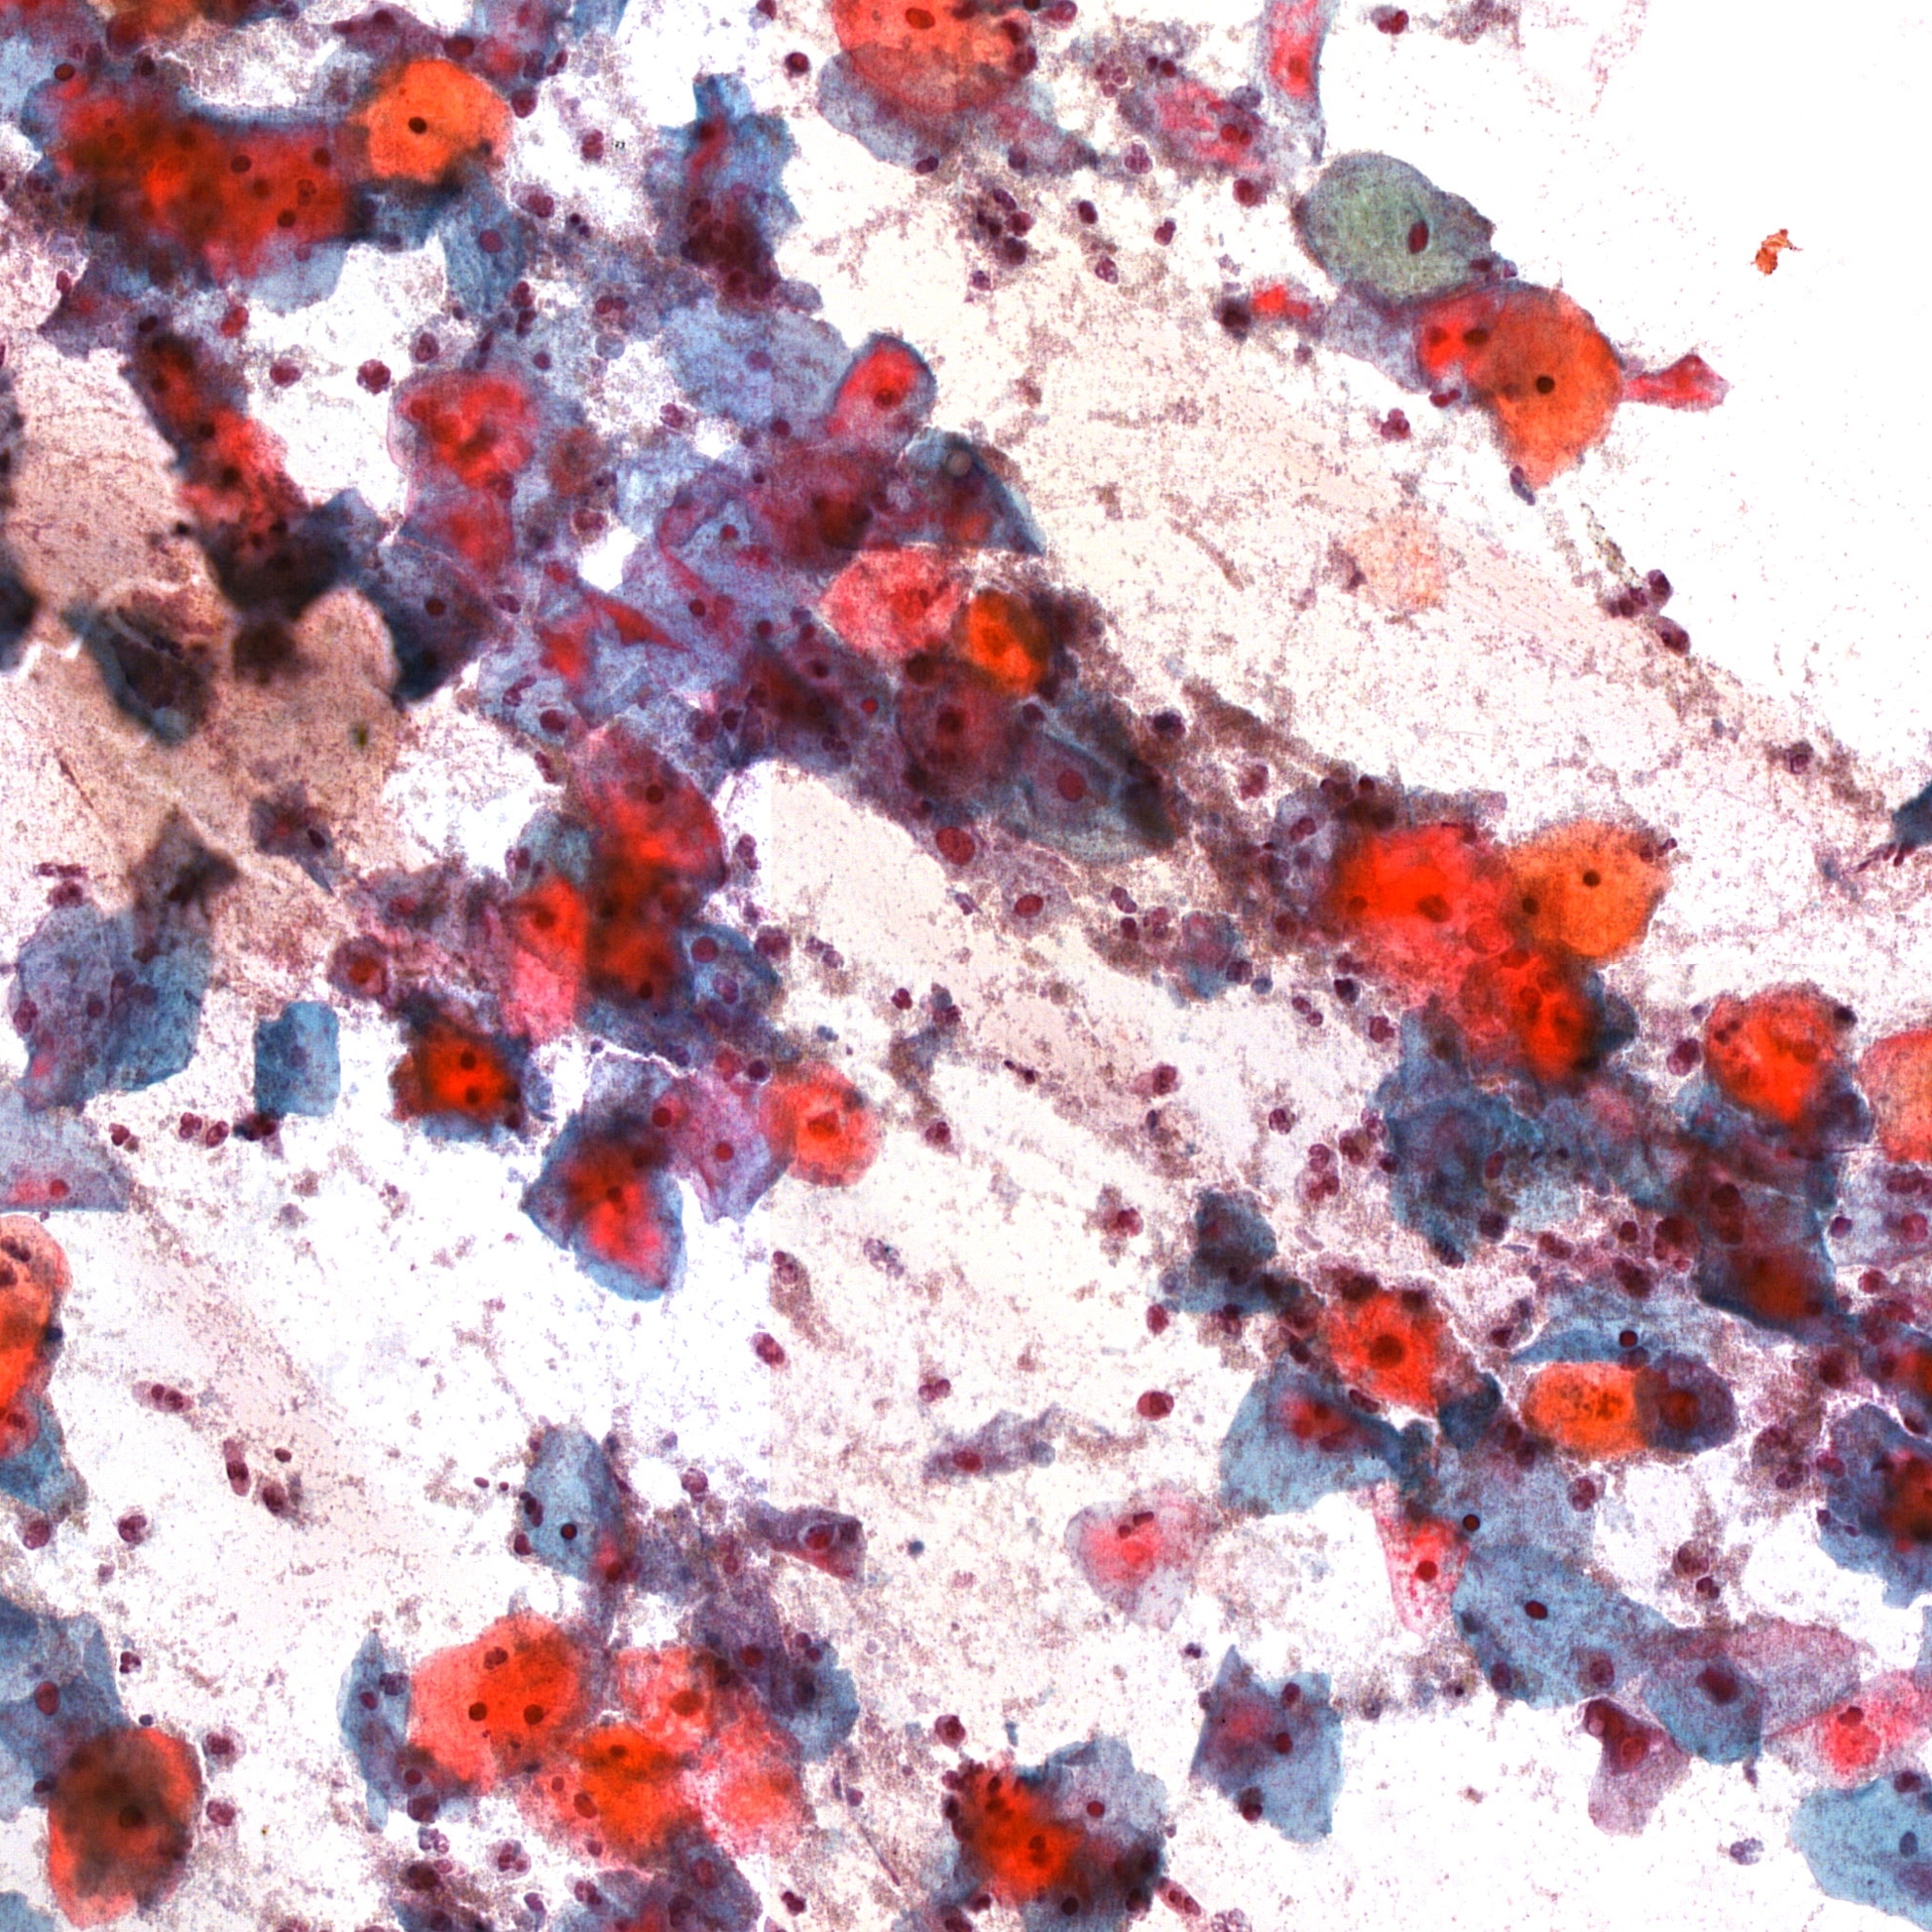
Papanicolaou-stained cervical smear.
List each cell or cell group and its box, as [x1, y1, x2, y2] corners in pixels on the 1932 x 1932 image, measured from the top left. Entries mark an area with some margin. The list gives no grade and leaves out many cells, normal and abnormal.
- [481, 0, 707, 105]: not interpretable
- [0, 698, 226, 963]: not interpretable
- [0, 819, 286, 1179]: normal, NILM
- [1596, 911, 1931, 1217]: not interpretable
- [0, 1129, 164, 1559]: not interpretable
- [1107, 1601, 1429, 1932]: normal, NILM
- [1712, 1683, 1932, 1931]: not interpretable
- [0, 1809, 135, 1932]: not interpretable